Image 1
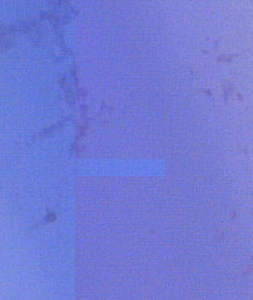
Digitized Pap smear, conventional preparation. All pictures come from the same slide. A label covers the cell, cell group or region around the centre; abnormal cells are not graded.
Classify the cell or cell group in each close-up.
Classified as not interpretable.
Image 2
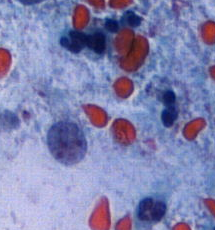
Read as not interpretable.
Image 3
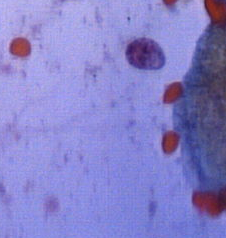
Classified as not interpretable.
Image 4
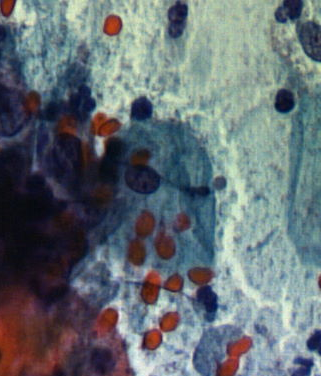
Seen here: not interpretable.